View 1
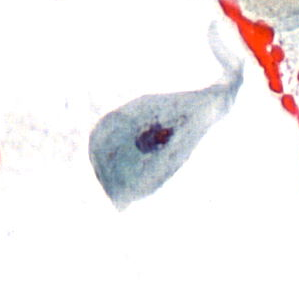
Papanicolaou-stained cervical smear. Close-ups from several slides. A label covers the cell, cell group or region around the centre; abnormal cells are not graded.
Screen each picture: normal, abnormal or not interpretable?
Seen here: normal, NILM.
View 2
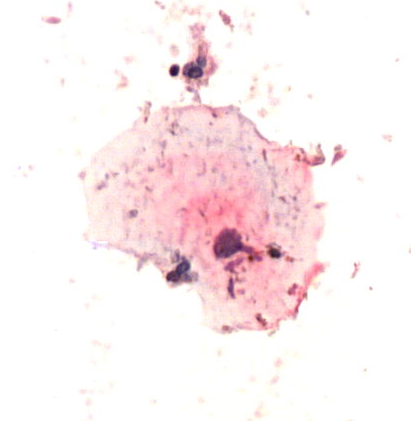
Seen here: normal, NILM.
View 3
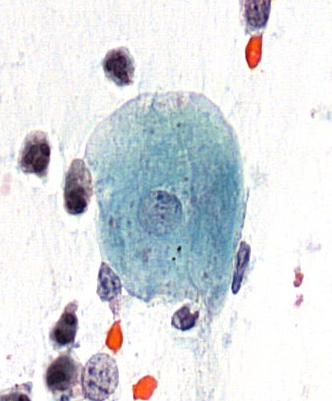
Interpretation: normal, NILM.
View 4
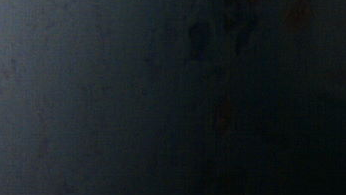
Seen here: not suitable for evaluation.